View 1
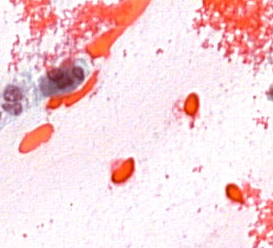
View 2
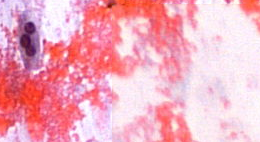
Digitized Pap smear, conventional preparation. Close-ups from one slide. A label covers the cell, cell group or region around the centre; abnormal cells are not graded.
View 1: unsuitable for assessment
View 2: unsuitable for assessment